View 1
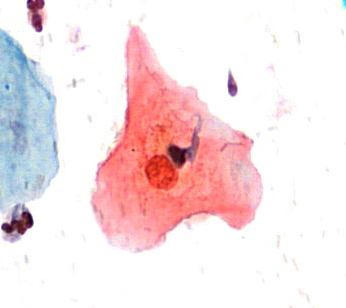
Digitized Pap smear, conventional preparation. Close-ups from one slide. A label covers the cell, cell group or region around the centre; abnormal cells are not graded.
Screening result: no epithelial abnormality (NILM)
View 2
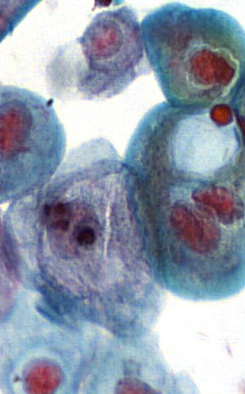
Screening result: abnormal epithelial cells
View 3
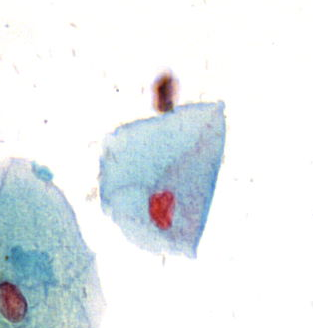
Screening result: no epithelial abnormality (NILM)
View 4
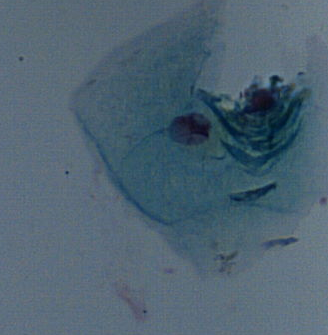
Screening result: no epithelial abnormality (NILM)
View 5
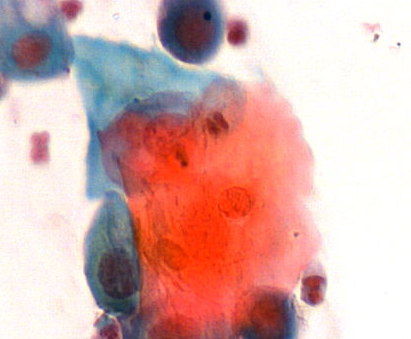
Screening result: no epithelial abnormality (NILM)